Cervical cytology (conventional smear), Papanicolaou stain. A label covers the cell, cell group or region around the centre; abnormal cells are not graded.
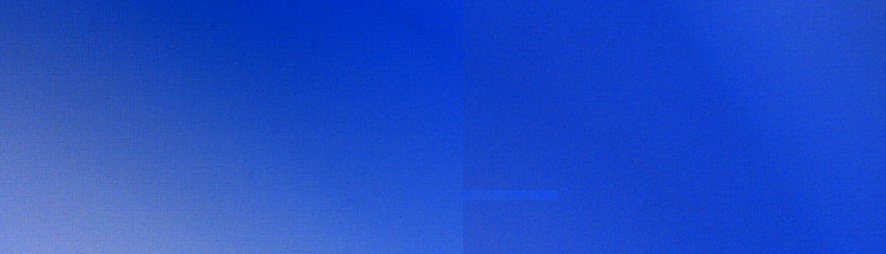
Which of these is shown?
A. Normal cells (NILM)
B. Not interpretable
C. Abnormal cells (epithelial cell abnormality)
B. Not interpretable